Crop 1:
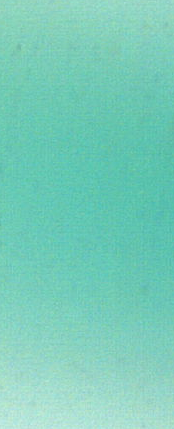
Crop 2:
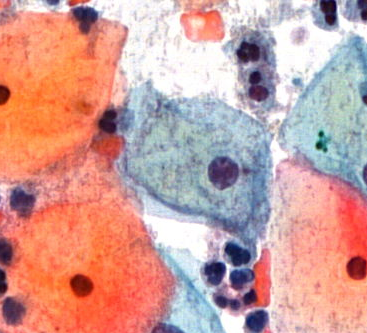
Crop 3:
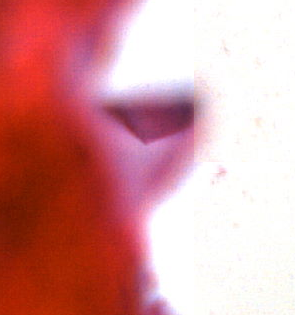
Papanicolaou-stained cervical smear.
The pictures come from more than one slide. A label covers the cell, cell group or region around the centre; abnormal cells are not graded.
Crop 1: not interpretable
Crop 2: normal cells (NILM)
Crop 3: not interpretable